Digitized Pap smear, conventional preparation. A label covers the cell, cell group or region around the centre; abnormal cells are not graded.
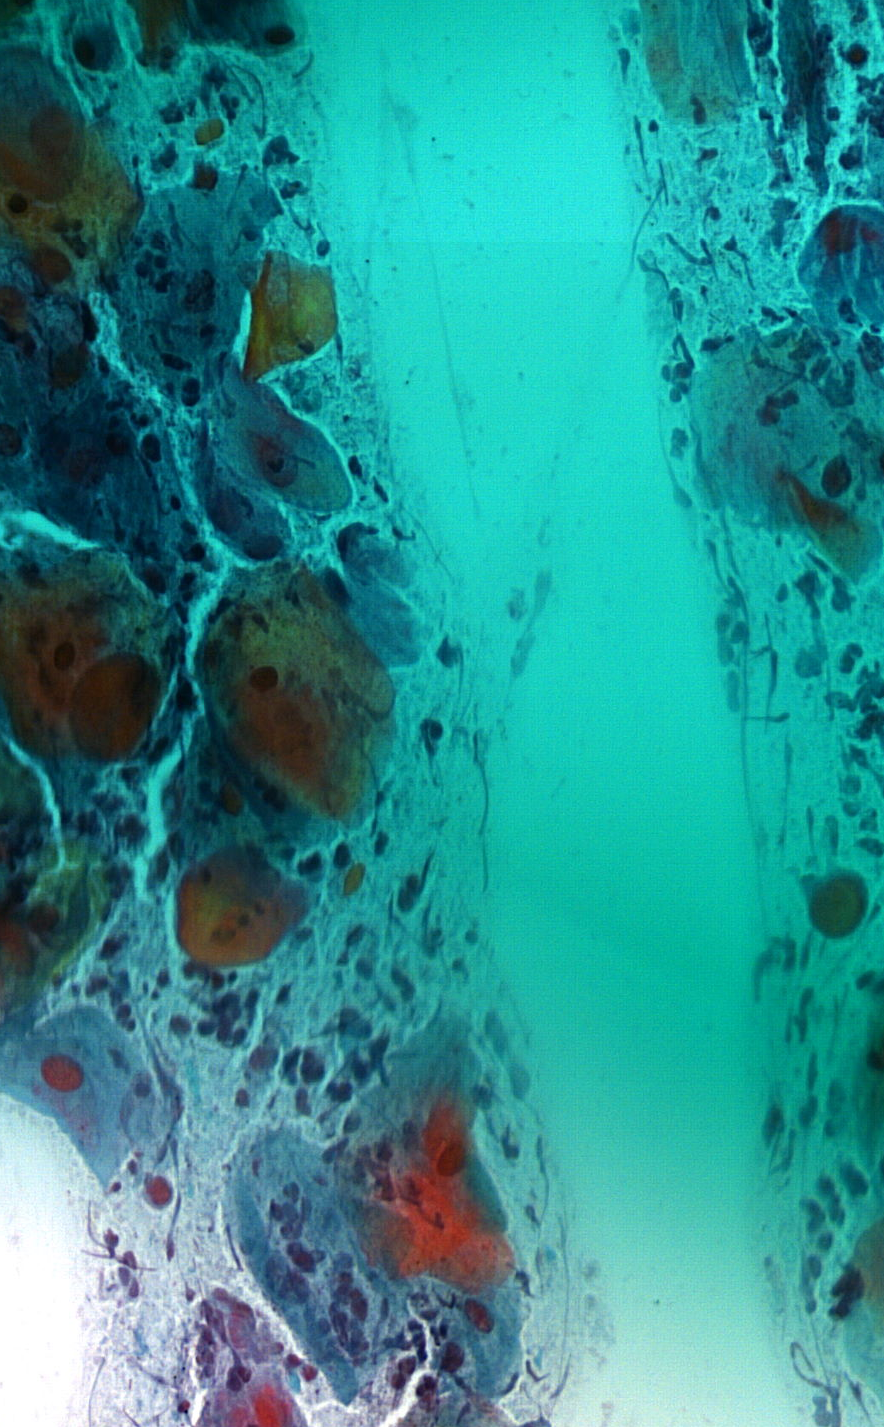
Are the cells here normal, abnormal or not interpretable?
Seen here: negative for intraepithelial lesion or malignancy (NILM).